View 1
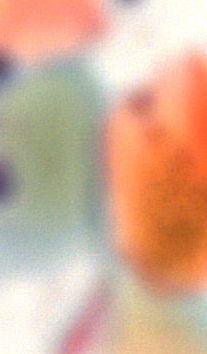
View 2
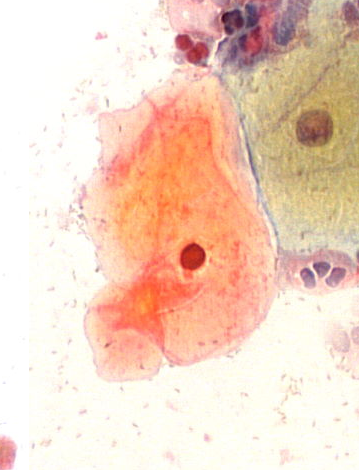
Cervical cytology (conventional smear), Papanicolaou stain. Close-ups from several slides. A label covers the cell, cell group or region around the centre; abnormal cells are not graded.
{"view_1": "not interpretable", "view_2": "normal cells (NILM)"}